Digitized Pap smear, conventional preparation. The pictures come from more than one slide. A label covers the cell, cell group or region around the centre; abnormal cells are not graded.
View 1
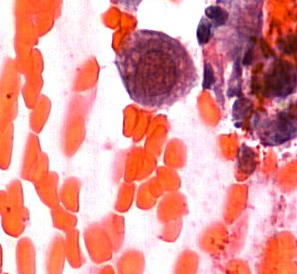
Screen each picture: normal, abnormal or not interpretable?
Seen here: epithelial cell abnormality.
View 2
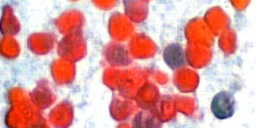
Read as unsuitable for assessment.